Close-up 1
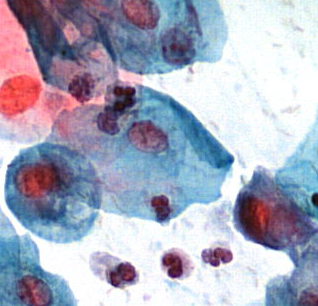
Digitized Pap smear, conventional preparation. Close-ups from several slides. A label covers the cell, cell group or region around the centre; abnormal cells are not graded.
Screening result: no epithelial abnormality (NILM)
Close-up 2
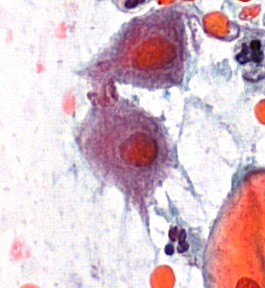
Screening result: epithelial cell abnormality
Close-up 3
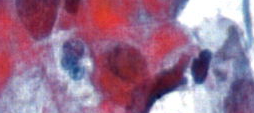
Screening result: not interpretable
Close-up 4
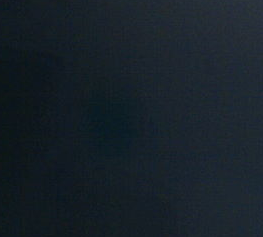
Screening result: not interpretable